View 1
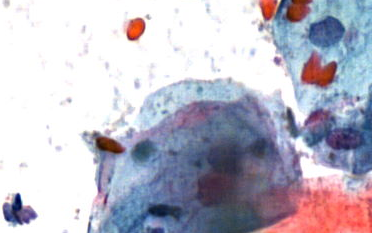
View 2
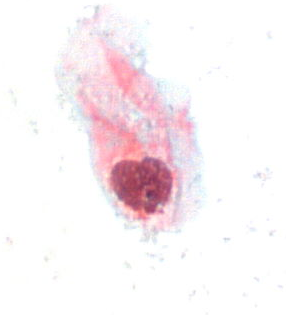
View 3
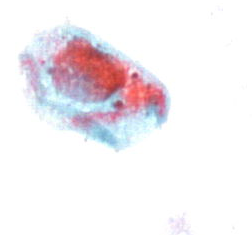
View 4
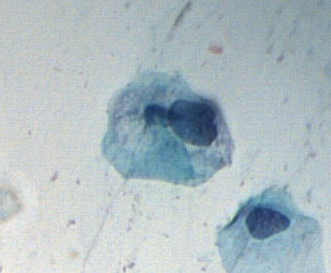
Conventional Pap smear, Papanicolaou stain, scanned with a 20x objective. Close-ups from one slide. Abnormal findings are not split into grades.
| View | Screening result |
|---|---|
| 1 | normal cells (NILM) |
| 2 | abnormal cells (epithelial cell abnormality) |
| 3 | abnormal cells (epithelial cell abnormality) |
| 4 | abnormal cells (epithelial cell abnormality) |